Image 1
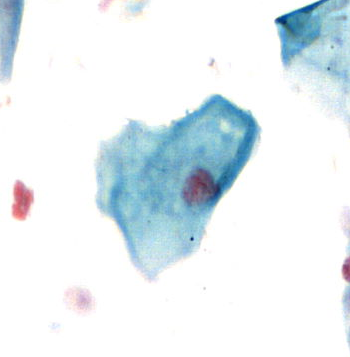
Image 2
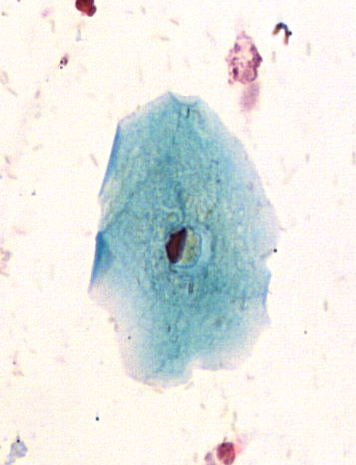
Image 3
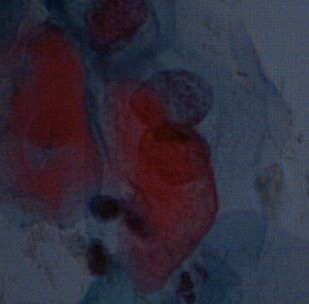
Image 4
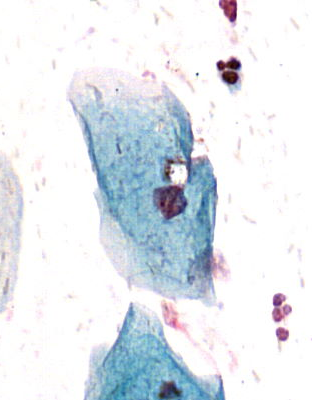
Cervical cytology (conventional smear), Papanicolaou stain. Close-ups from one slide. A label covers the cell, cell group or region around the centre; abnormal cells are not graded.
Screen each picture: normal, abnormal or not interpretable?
Image 1: no epithelial abnormality (NILM)
Image 2: no epithelial abnormality (NILM)
Image 3: epithelial cell abnormality
Image 4: no epithelial abnormality (NILM)